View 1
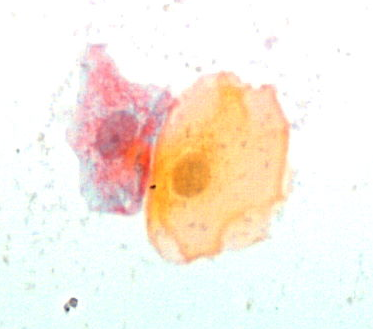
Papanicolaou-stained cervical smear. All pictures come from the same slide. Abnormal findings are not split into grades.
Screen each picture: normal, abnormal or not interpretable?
No epithelial abnormality (NILM).
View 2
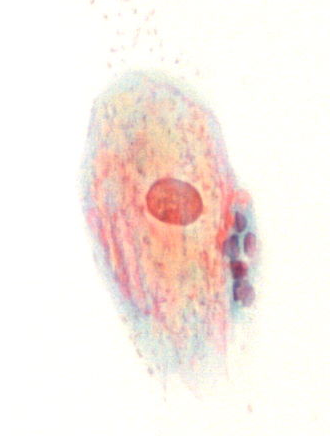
No epithelial abnormality (NILM).
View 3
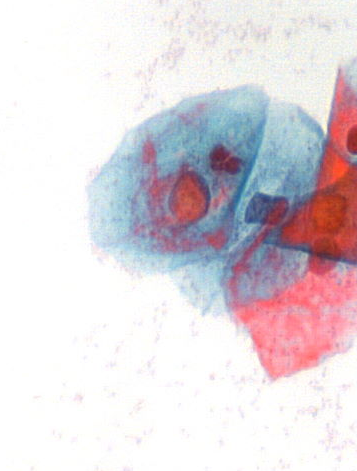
Interpretation: no epithelial abnormality (NILM).
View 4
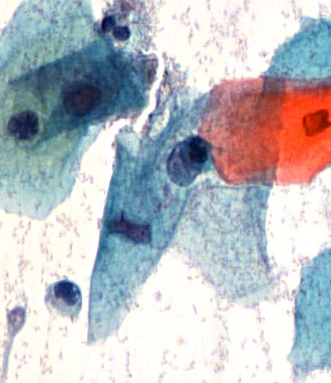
Interpretation: no epithelial abnormality (NILM).